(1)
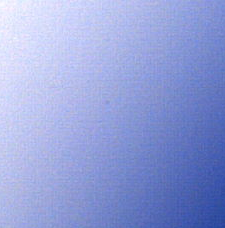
Digitized Pap smear, conventional preparation.
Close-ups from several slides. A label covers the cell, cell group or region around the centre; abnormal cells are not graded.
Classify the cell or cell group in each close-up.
Read as not interpretable.
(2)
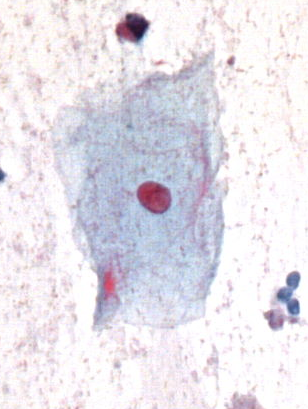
Classified as normal, NILM.
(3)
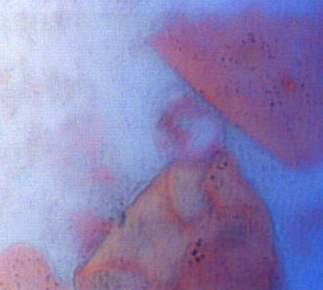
Seen here: not interpretable.
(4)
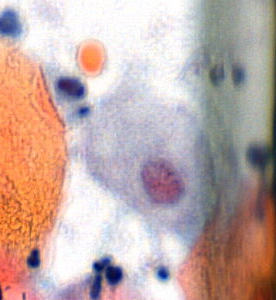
Interpretation: not interpretable.
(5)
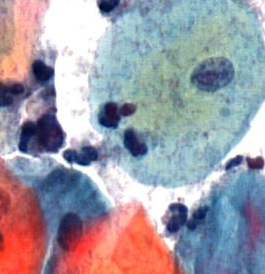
Seen here: normal, NILM.
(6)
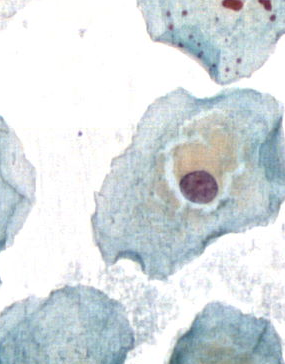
Normal, NILM.
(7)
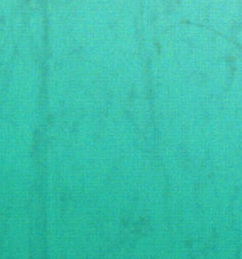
Seen here: not interpretable.
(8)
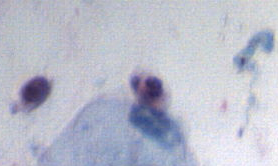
Not interpretable.